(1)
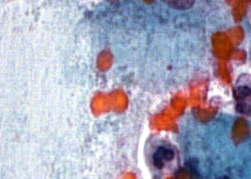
Cervical cytology (conventional smear), Papanicolaou stain.
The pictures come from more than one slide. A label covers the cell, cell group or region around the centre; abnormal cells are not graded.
Screening result: normal cells (NILM)
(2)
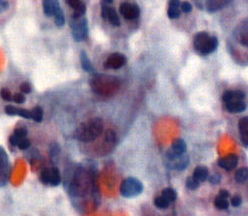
Screening result: not suitable for evaluation